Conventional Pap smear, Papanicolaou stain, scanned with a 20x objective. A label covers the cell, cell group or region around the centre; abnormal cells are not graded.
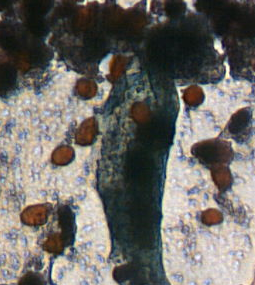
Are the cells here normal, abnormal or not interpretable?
Classified as not interpretable.